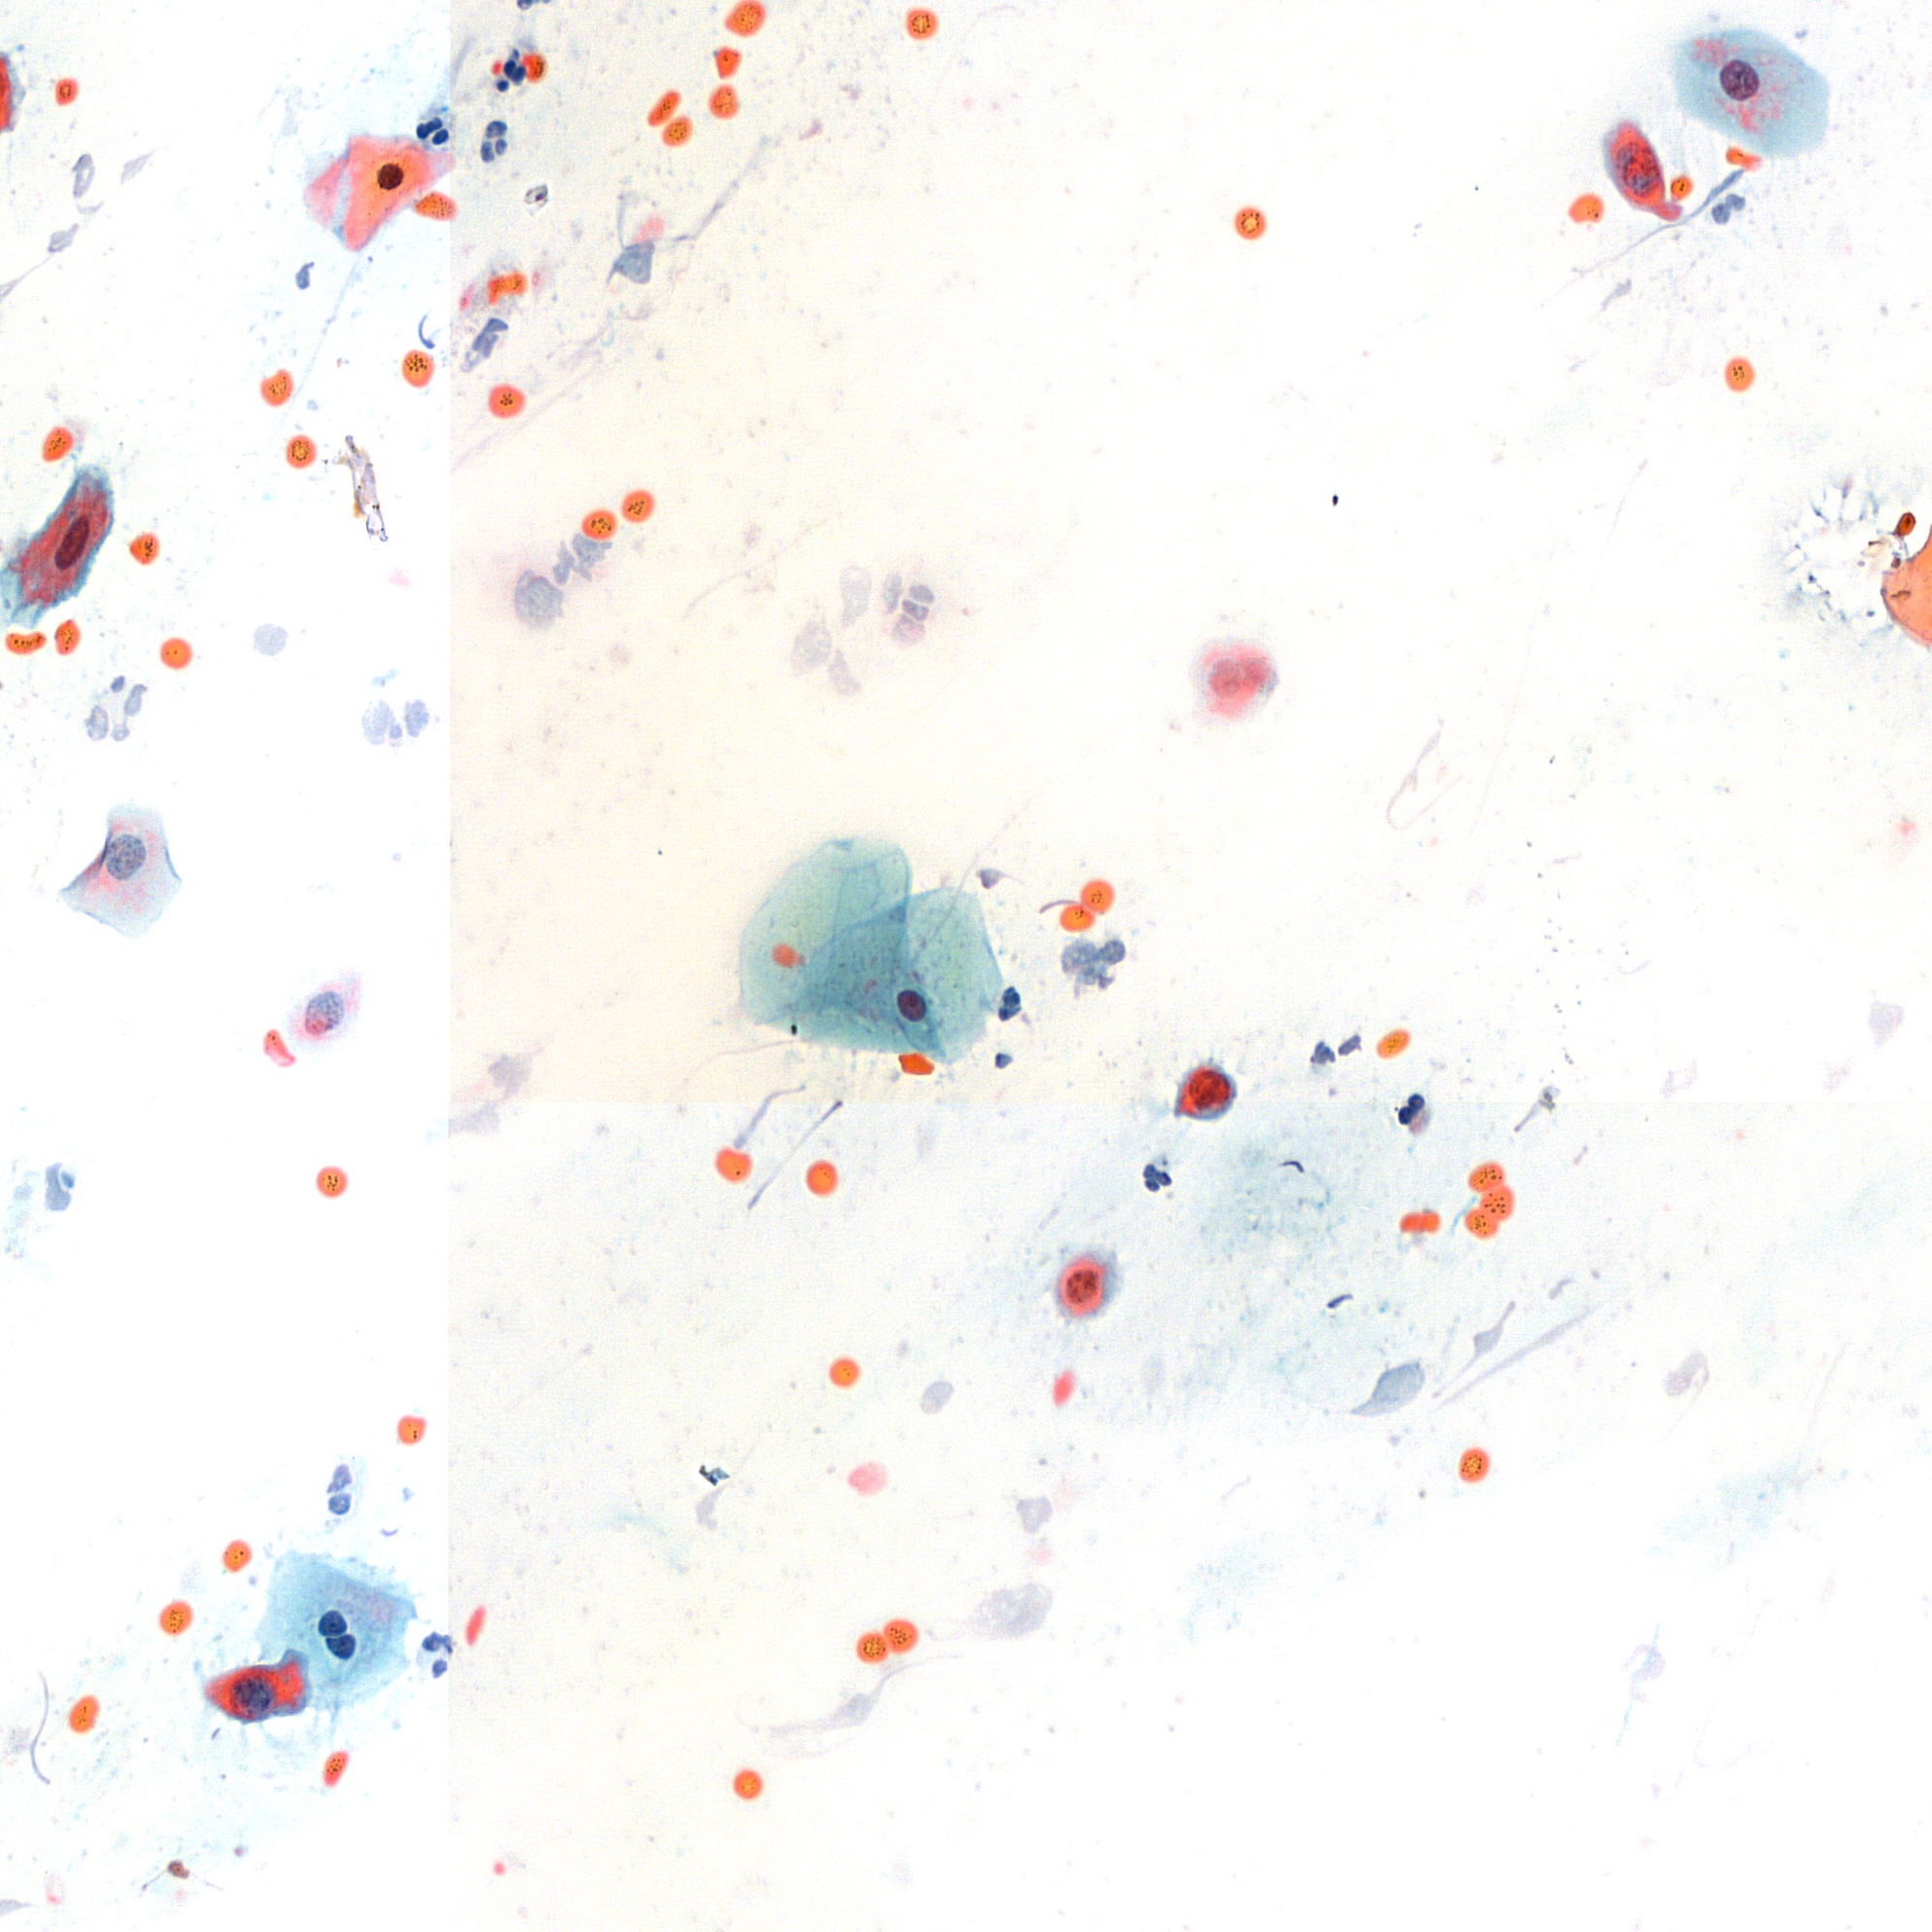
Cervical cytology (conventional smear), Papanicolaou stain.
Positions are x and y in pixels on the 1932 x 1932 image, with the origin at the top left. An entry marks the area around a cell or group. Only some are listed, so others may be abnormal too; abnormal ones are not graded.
Normal cells (NILM) at x=873, y=949